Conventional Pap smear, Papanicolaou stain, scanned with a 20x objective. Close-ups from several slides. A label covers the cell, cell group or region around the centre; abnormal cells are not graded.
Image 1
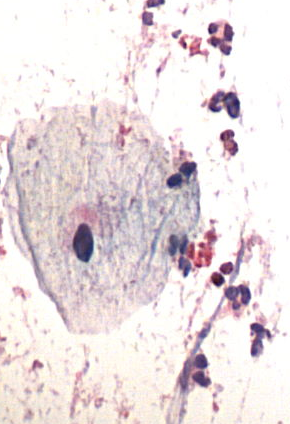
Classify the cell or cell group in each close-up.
Interpretation: normal cells (NILM).
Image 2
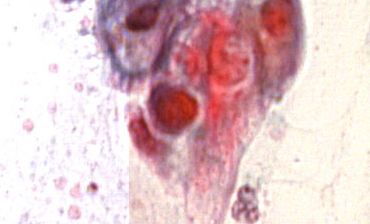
Read as epithelial cell abnormality.
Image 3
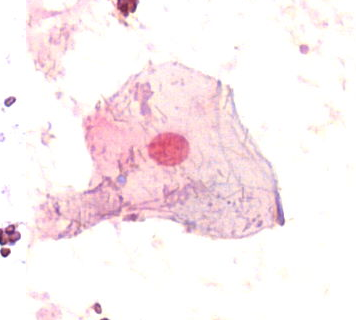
Seen here: normal cells (NILM).
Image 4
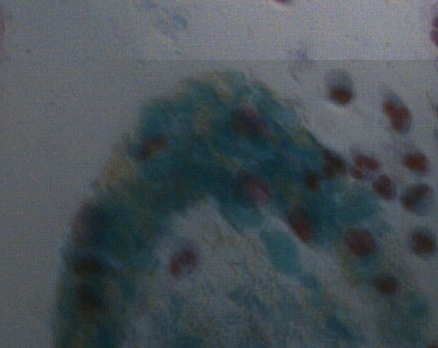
Not suitable for evaluation.
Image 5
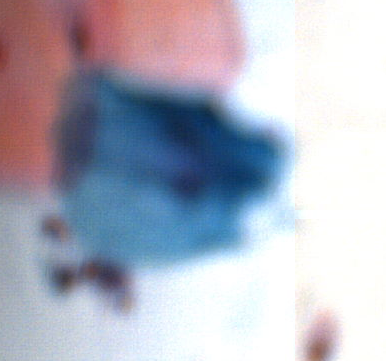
Classified as not suitable for evaluation.
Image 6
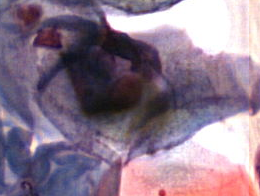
Not suitable for evaluation.